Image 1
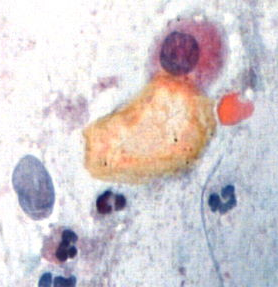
Papanicolaou-stained cervical smear.
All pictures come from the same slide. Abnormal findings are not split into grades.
Interpretation: not suitable for evaluation.
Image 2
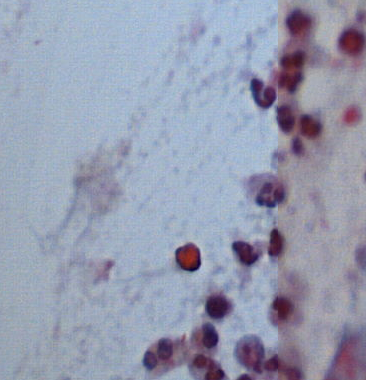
Interpretation: not suitable for evaluation.
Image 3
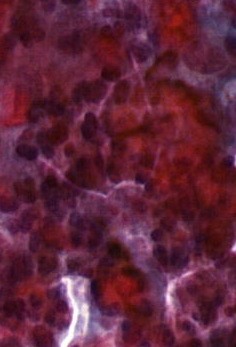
Classified as not suitable for evaluation.
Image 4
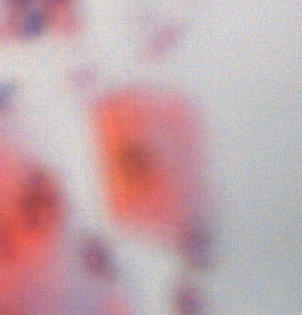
Read as not suitable for evaluation.
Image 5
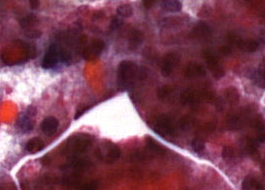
Seen here: not suitable for evaluation.
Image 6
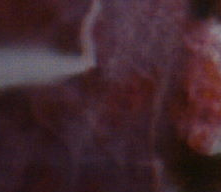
Not suitable for evaluation.
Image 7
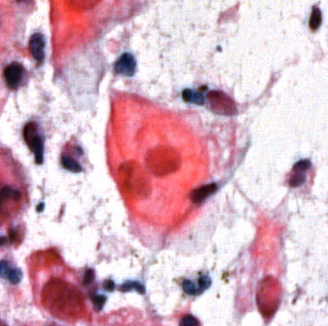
Read as abnormal cells (epithelial cell abnormality).
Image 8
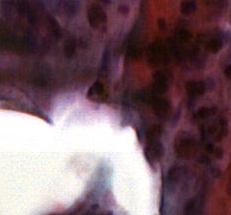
Interpretation: not suitable for evaluation.